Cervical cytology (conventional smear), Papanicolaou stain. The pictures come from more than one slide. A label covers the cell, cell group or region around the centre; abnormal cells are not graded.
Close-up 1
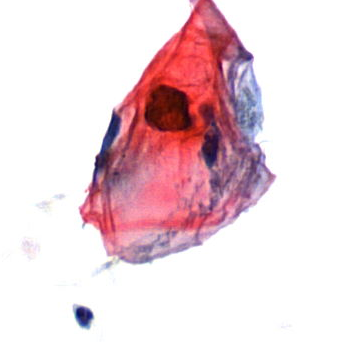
Abnormal epithelial cells.
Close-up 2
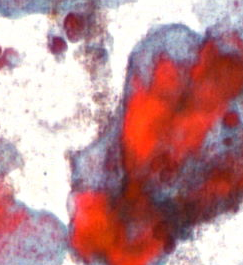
Classified as not suitable for evaluation.
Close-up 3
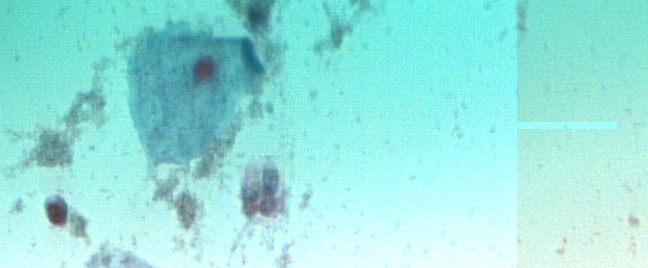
Classified as no epithelial abnormality (NILM).
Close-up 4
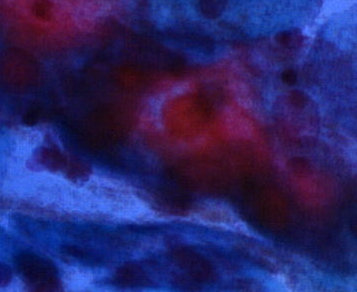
Classified as not suitable for evaluation.
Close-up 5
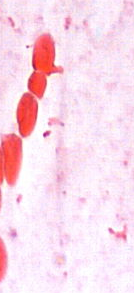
Classified as not suitable for evaluation.
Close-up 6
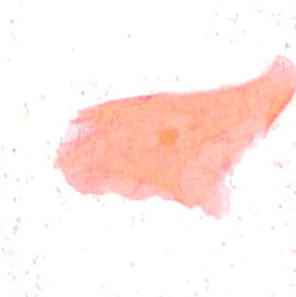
Classified as not suitable for evaluation.